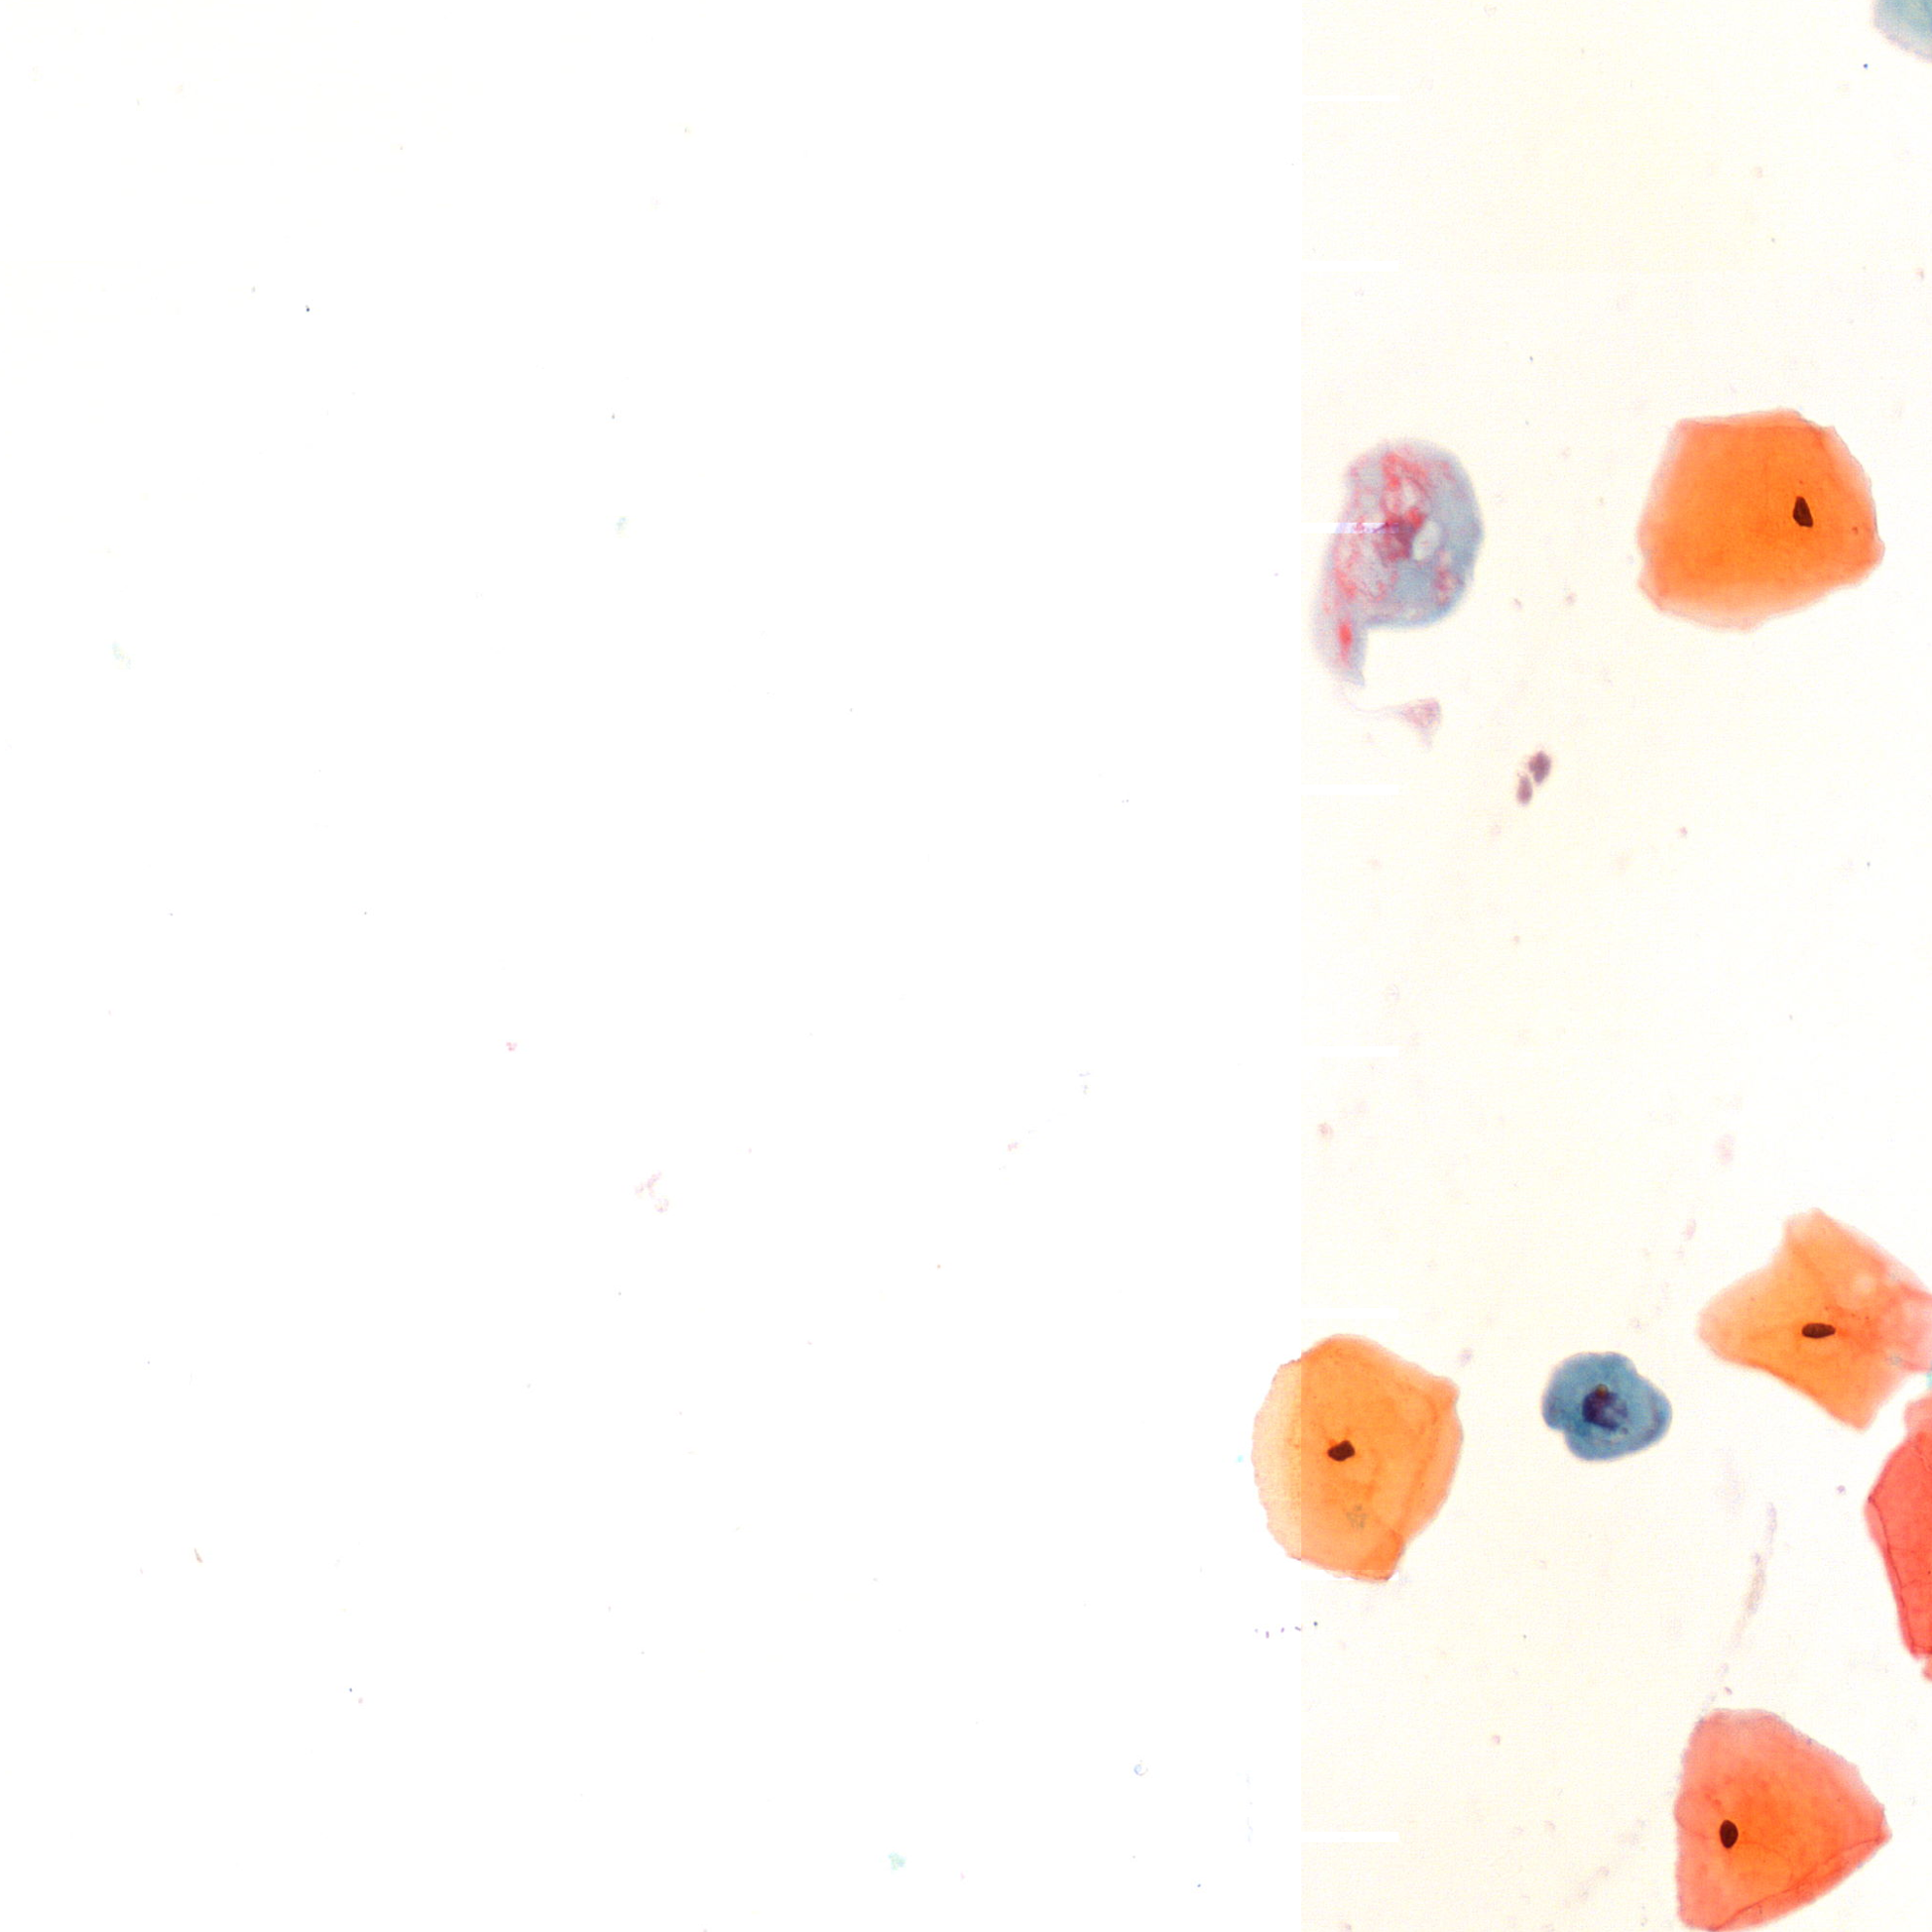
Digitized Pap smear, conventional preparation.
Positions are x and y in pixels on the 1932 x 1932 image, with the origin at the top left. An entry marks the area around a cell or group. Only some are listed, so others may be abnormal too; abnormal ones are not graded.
Normal, NILM at x=1738, y=521
Normal, NILM at x=1779, y=1308
Abnormal epithelial cells at x=1606, y=1406
Normal, NILM at x=1363, y=1456
Normal, NILM at x=1759, y=1775